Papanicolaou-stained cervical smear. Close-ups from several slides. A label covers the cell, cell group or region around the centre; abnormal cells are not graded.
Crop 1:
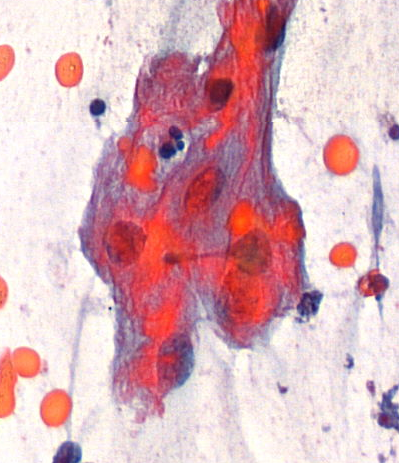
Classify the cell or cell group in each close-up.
Classified as epithelial cell abnormality.
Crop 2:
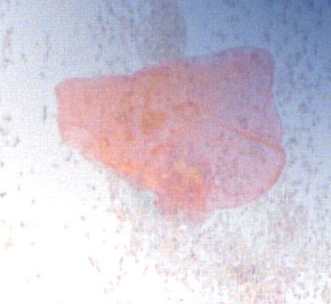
Read as unsuitable for assessment.
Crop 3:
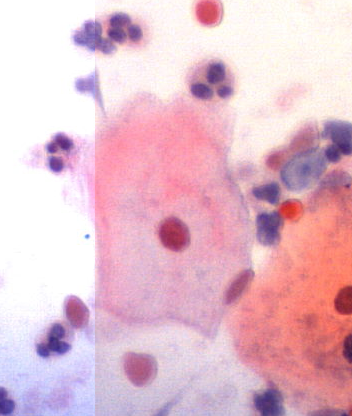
Normal, NILM.